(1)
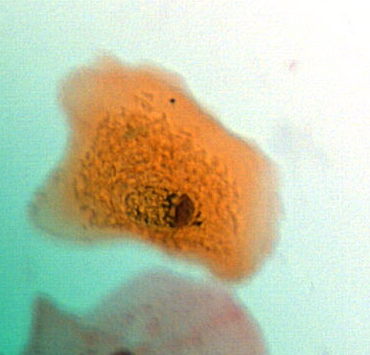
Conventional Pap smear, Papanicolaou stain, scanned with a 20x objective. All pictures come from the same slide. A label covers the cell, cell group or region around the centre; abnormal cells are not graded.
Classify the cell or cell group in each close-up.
Read as negative for intraepithelial lesion or malignancy (NILM).
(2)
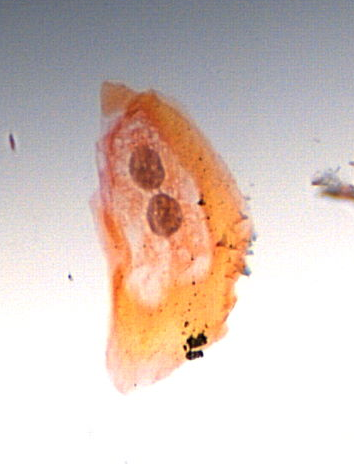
Read as epithelial cell abnormality.
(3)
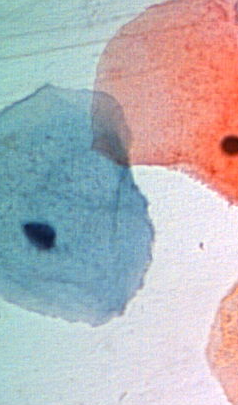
Classified as negative for intraepithelial lesion or malignancy (NILM).
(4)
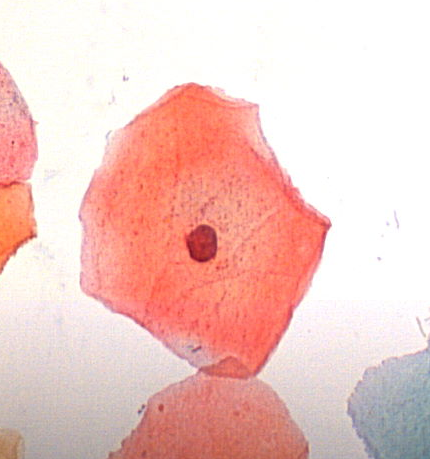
Interpretation: negative for intraepithelial lesion or malignancy (NILM).